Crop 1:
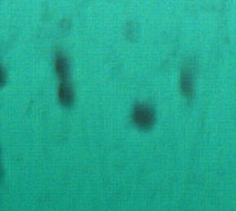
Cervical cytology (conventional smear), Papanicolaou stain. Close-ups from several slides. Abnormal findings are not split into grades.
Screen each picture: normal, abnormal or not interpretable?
Seen here: not interpretable.
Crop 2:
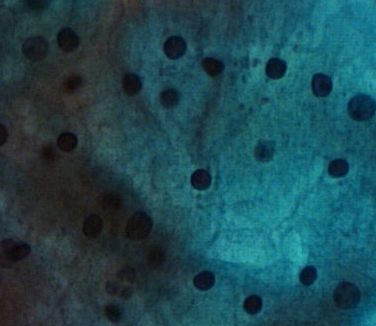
Read as normal, NILM.
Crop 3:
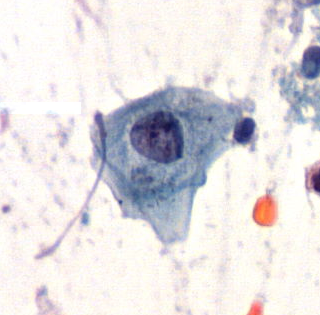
Seen here: abnormal cells (epithelial cell abnormality).
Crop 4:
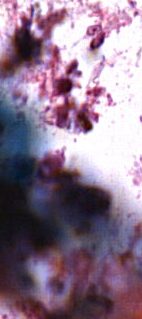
Seen here: not interpretable.
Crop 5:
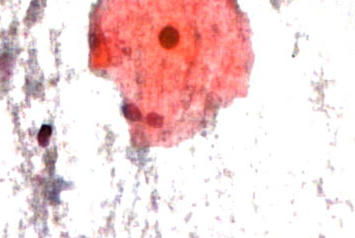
Read as not interpretable.
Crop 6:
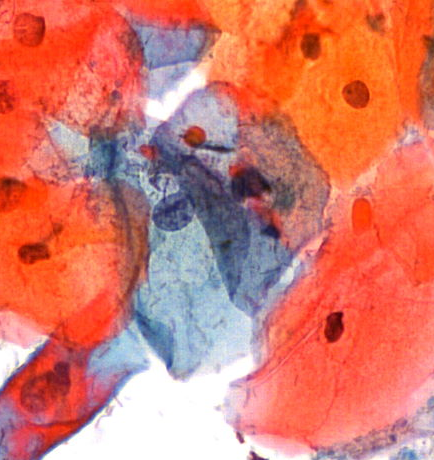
Read as normal, NILM.
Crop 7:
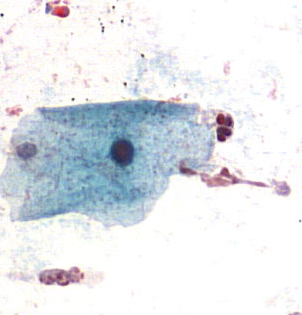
Seen here: normal, NILM.
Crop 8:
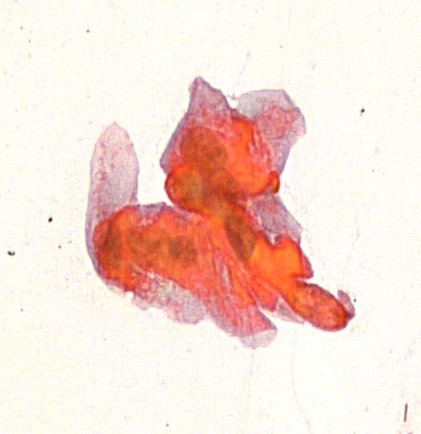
Classified as abnormal cells (epithelial cell abnormality).